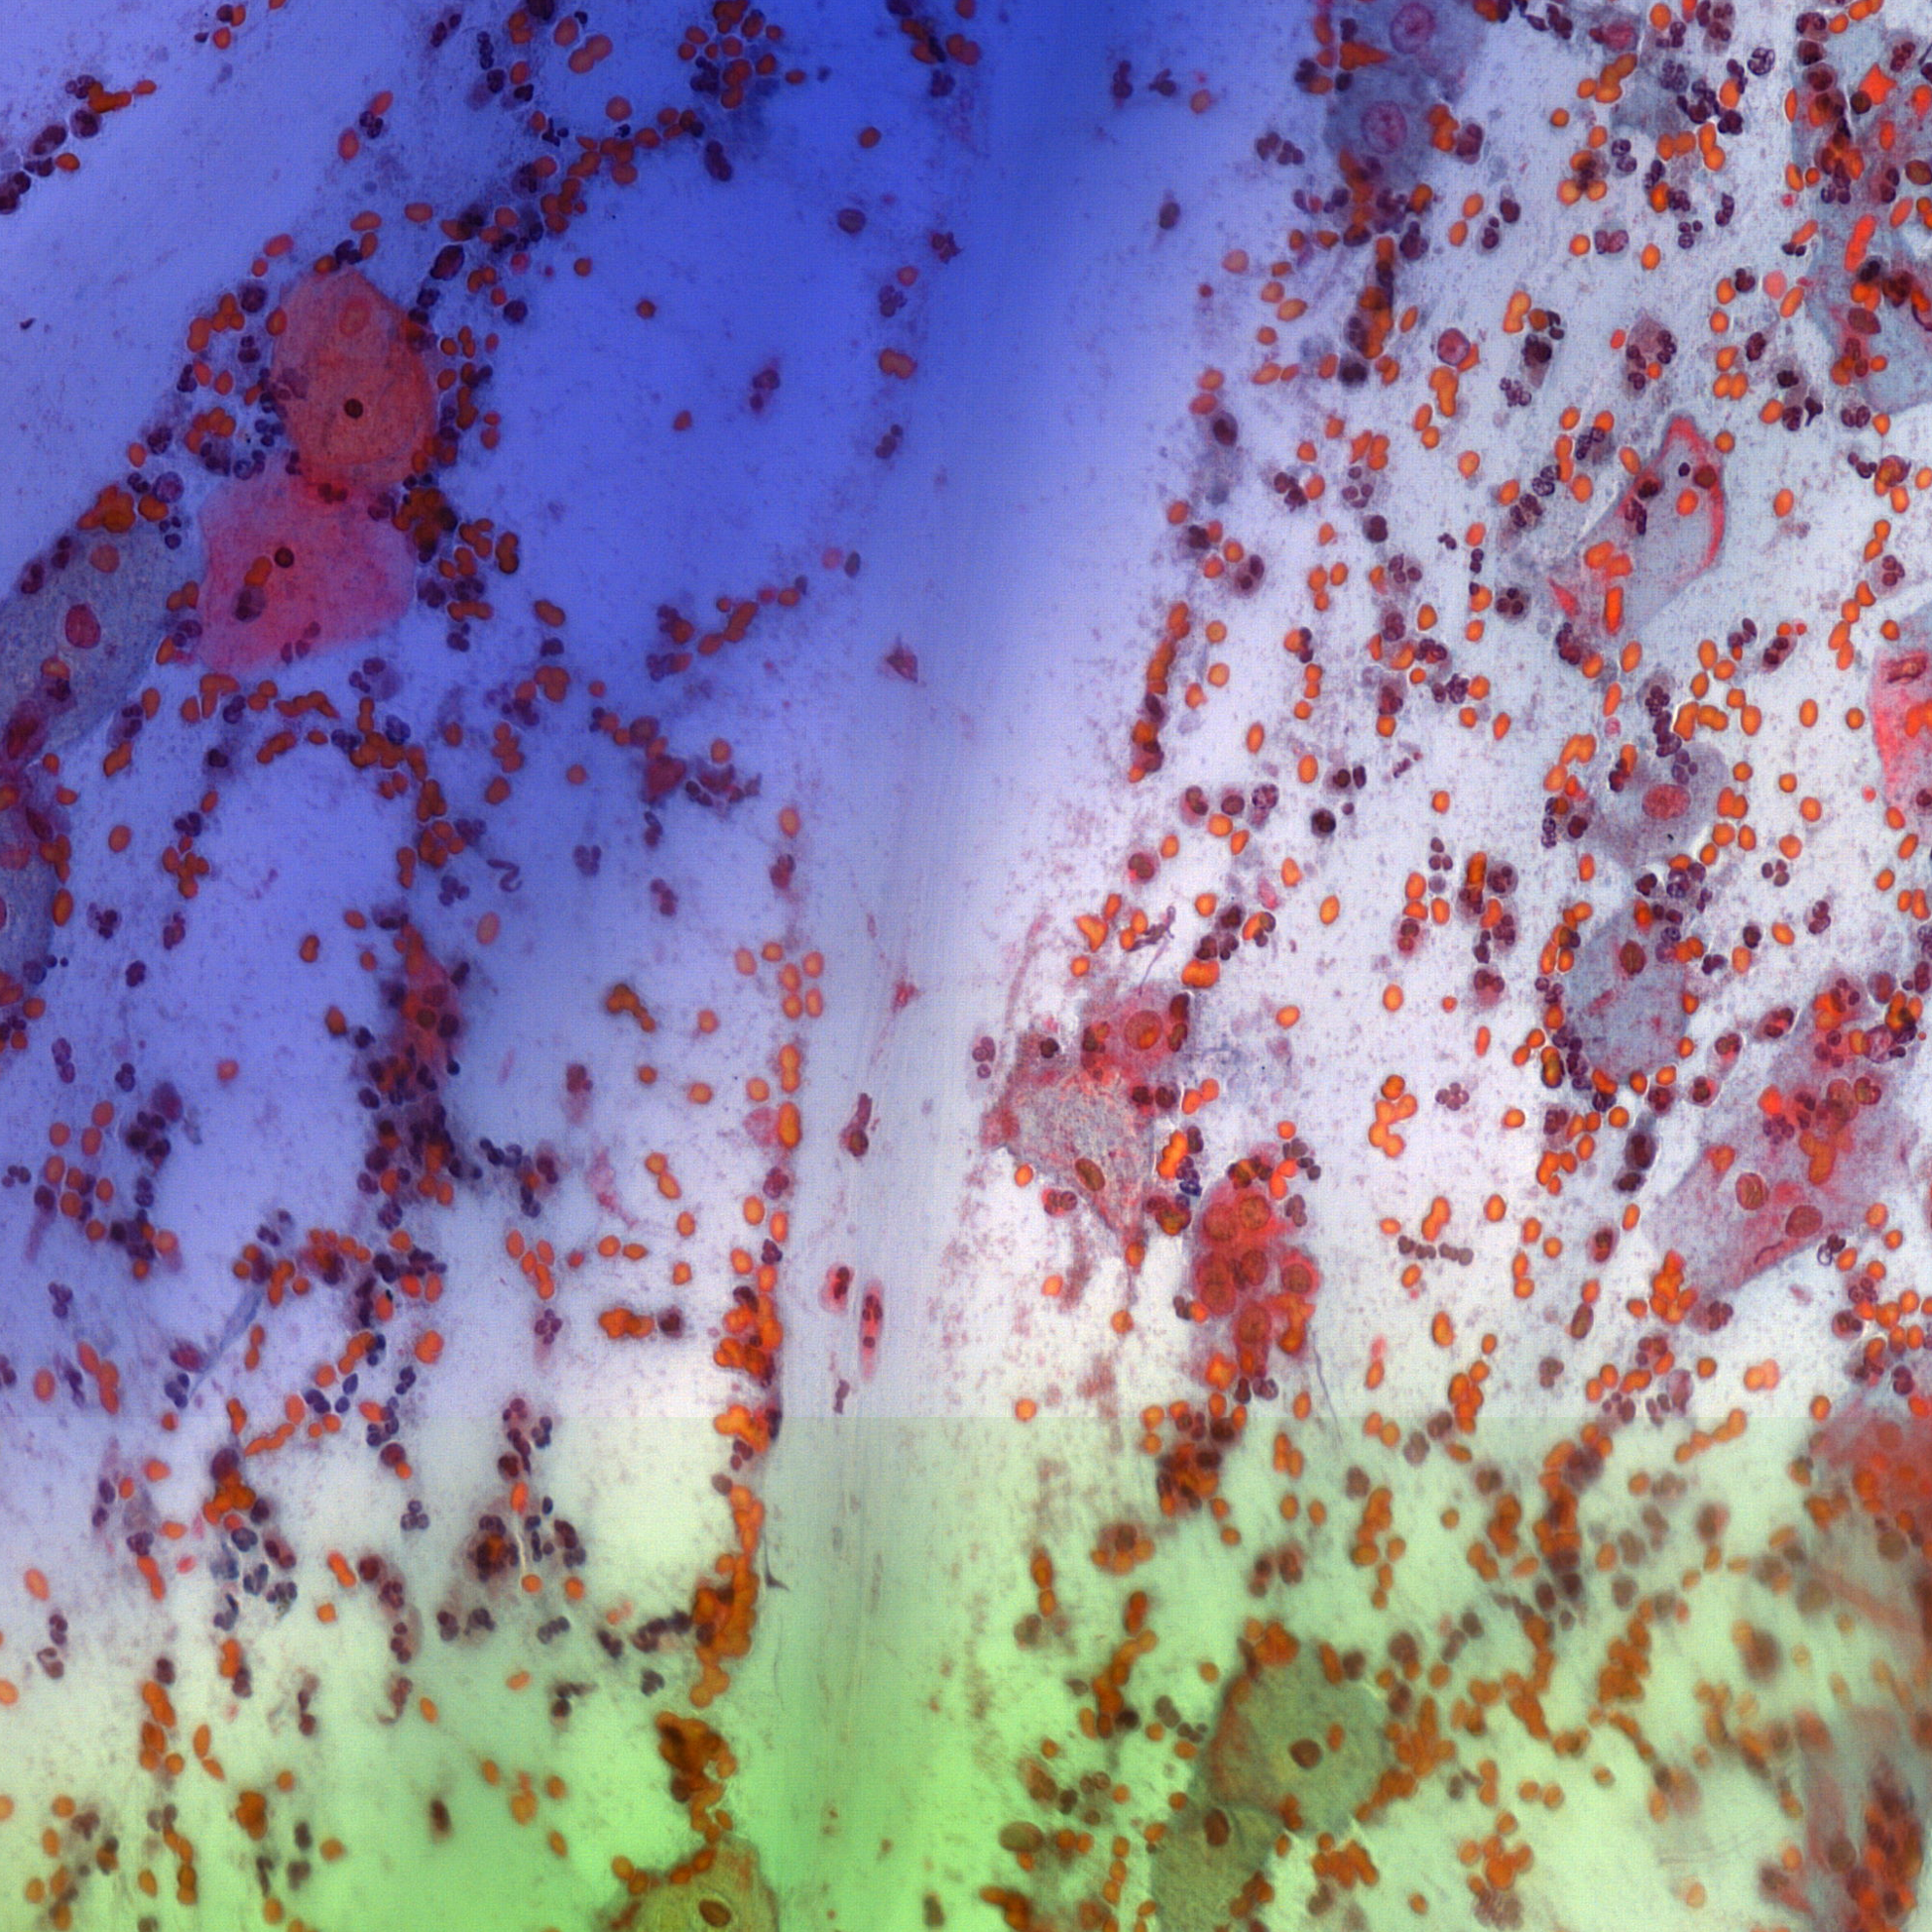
Conventional Pap smear, Papanicolaou stain, scanned with a 20x objective.
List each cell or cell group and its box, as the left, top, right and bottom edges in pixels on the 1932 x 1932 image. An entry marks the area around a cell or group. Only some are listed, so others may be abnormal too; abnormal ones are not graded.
- left=1732, top=1696, right=1932, bottom=1932: unsuitable for assessment